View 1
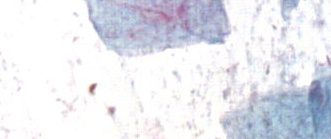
Cervical cytology (conventional smear), Papanicolaou stain.
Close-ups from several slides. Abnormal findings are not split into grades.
Seen here: unsuitable for assessment.
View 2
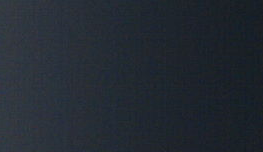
Classified as unsuitable for assessment.
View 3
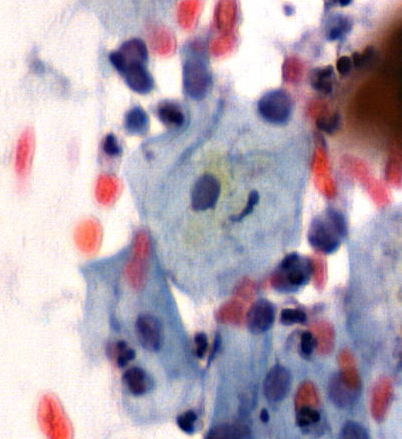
Interpretation: normal, NILM.
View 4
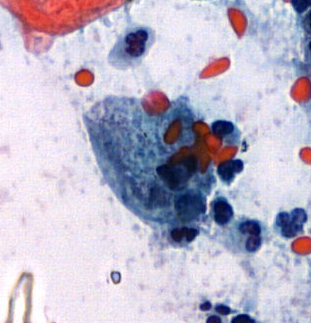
Read as unsuitable for assessment.
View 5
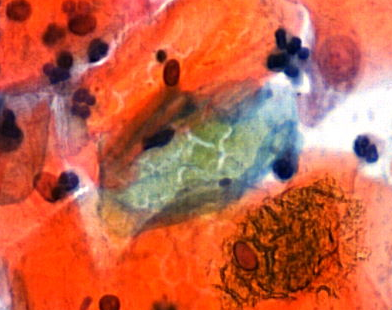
Seen here: unsuitable for assessment.
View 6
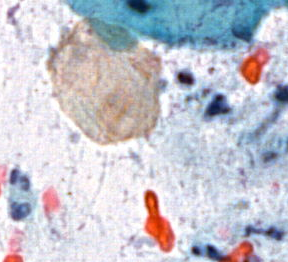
Classified as unsuitable for assessment.